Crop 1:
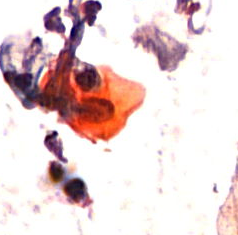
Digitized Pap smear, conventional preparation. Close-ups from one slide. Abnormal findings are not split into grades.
Screening result: epithelial cell abnormality
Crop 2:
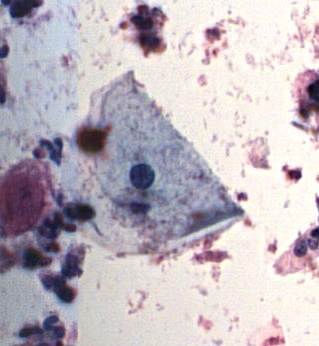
Screening result: no epithelial abnormality (NILM)
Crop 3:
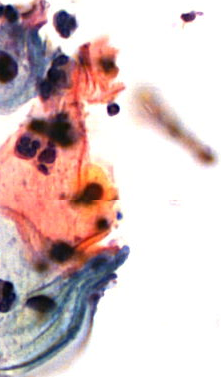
Screening result: no epithelial abnormality (NILM)
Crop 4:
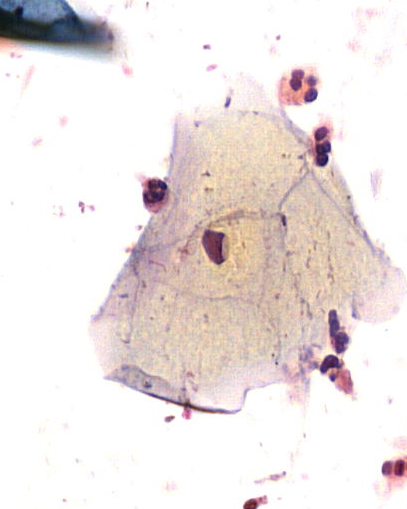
Screening result: no epithelial abnormality (NILM)
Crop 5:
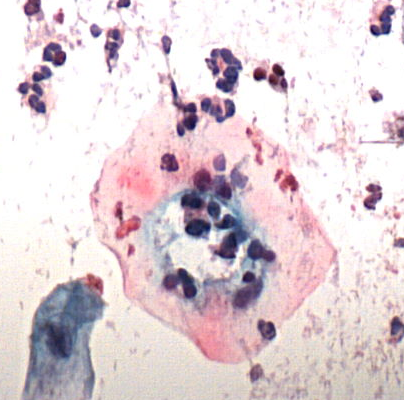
Screening result: no epithelial abnormality (NILM)